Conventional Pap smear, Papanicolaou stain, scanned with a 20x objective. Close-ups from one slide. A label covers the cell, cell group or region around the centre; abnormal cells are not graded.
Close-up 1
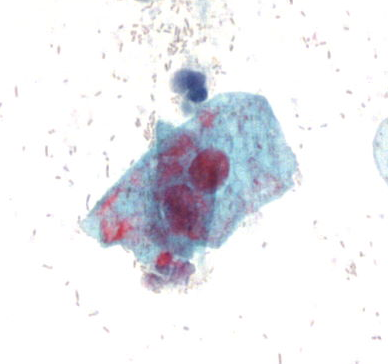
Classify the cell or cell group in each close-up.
Classified as epithelial cell abnormality.
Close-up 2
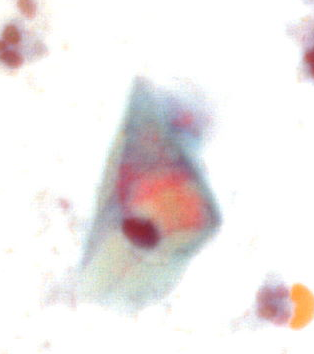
Unsuitable for assessment.
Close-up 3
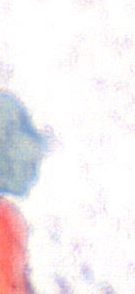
Seen here: unsuitable for assessment.
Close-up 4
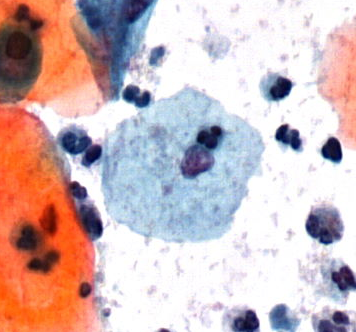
No epithelial abnormality (NILM).
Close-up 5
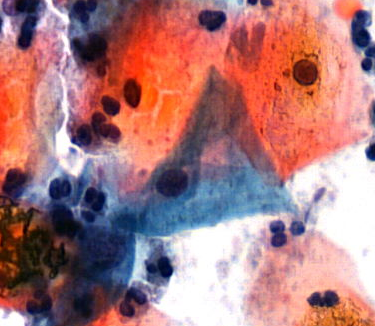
Read as no epithelial abnormality (NILM).